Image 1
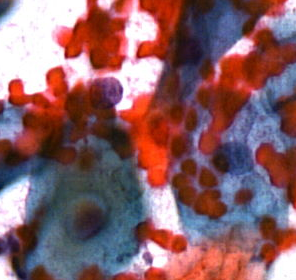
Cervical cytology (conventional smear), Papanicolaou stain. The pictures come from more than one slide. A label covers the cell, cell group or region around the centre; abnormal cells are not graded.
{"screening_result": "normal cells (NILM)"}
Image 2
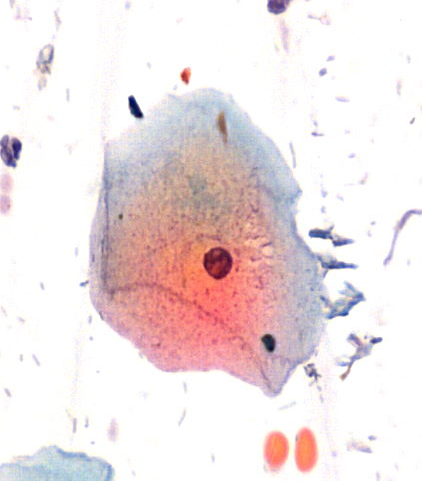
{"screening_result": "normal cells (NILM)"}
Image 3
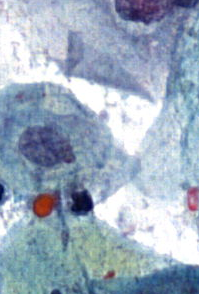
{"screening_result": "abnormal cells (epithelial cell abnormality)"}
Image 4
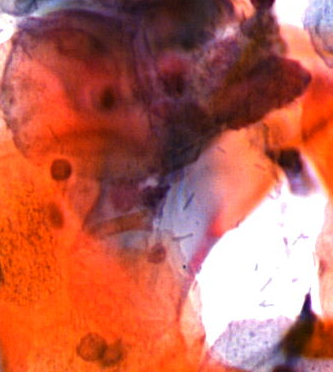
{"screening_result": "normal cells (NILM)"}
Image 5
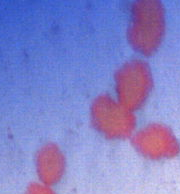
{"screening_result": "not interpretable"}
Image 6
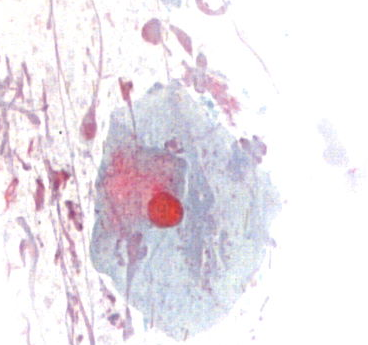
{"screening_result": "normal cells (NILM)"}
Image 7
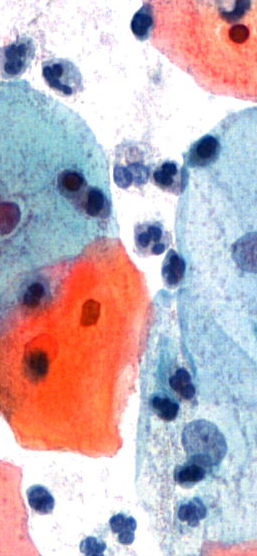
{"screening_result": "normal cells (NILM)"}
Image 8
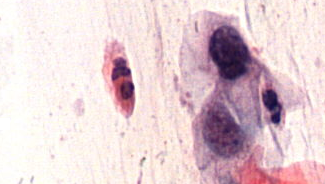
{"screening_result": "abnormal cells (epithelial cell abnormality)"}